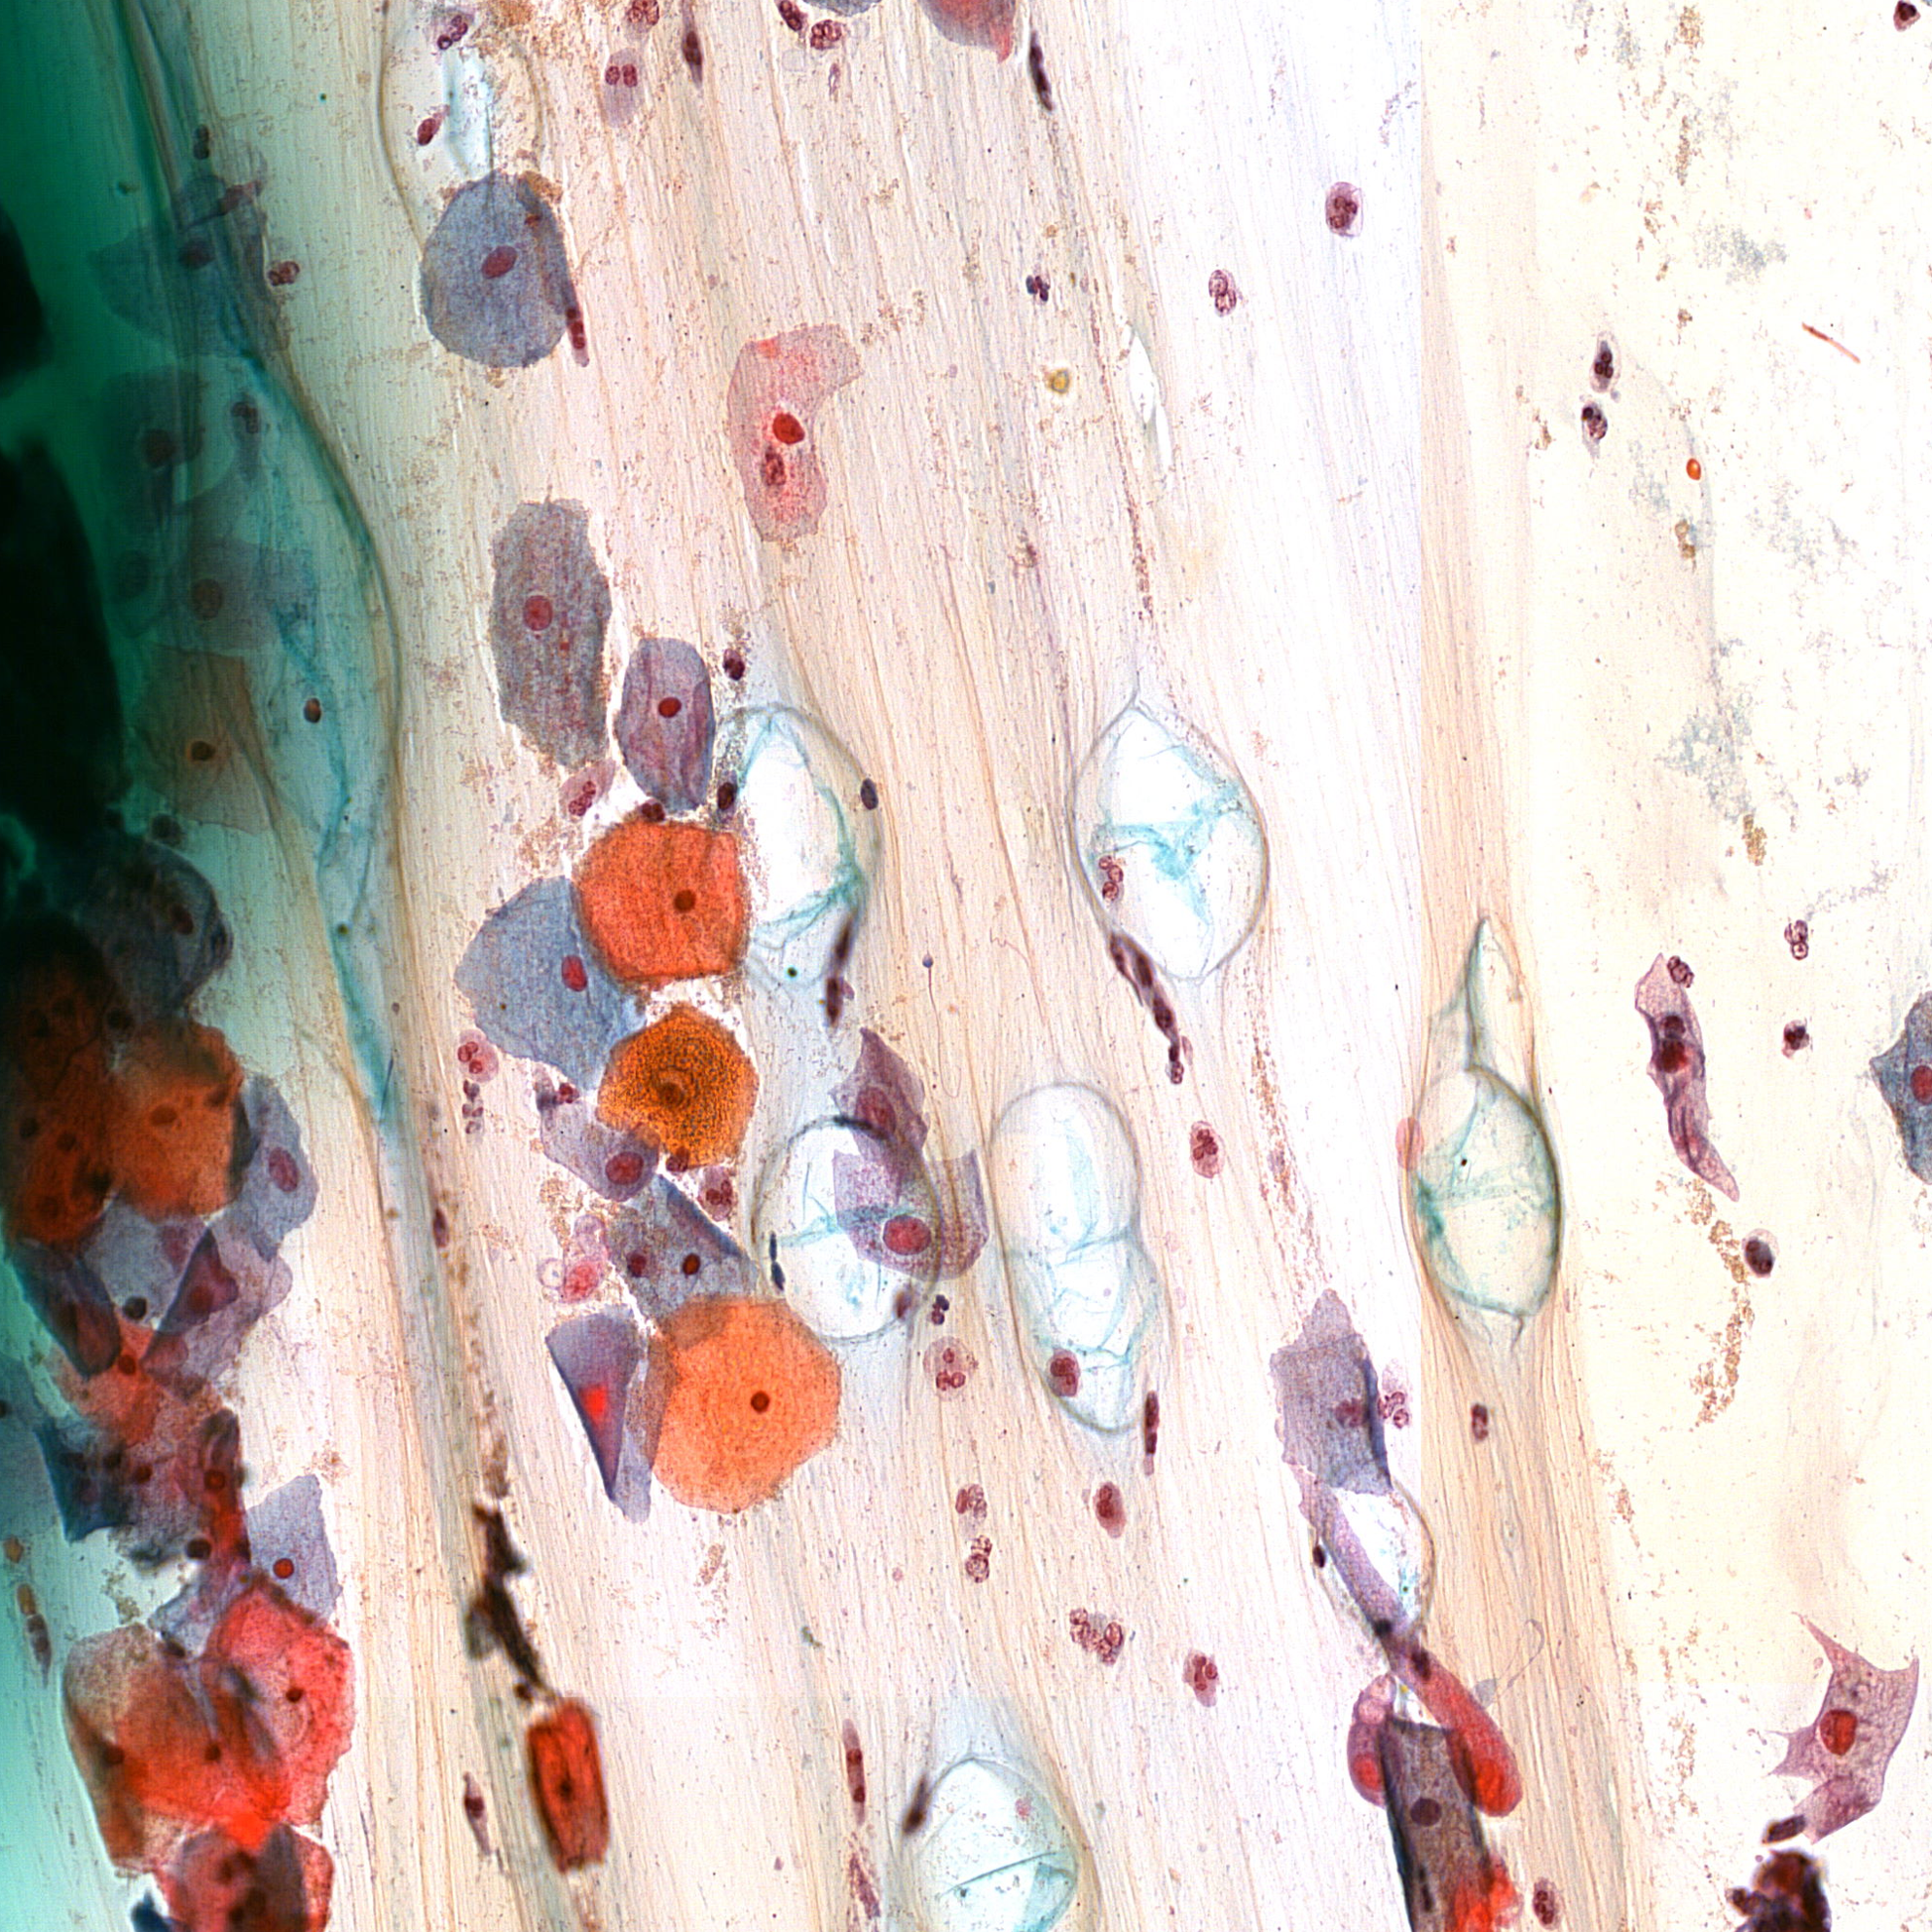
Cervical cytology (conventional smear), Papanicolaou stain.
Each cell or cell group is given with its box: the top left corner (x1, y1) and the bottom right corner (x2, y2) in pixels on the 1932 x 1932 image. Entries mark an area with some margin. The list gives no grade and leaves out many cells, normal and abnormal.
Abnormal epithelial cells at x1=482, y1=1215, x2=939, y2=1592
Abnormal epithelial cells at x1=1697, y1=1564, x2=1932, y2=1922